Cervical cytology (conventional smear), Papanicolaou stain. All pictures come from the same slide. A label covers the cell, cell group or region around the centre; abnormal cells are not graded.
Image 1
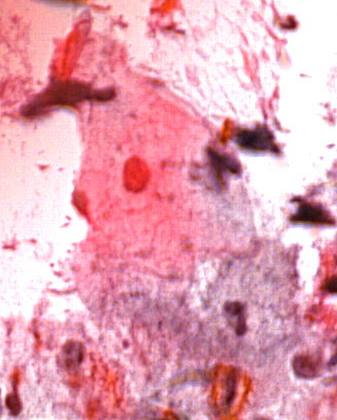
Classified as normal cells (NILM).
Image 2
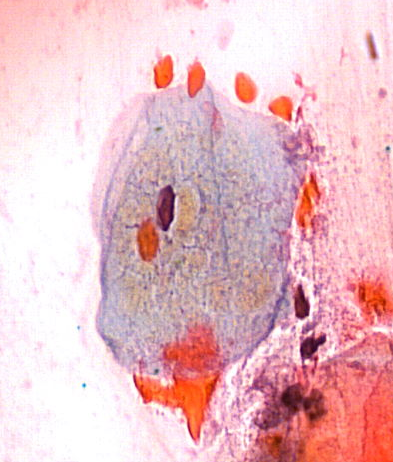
Classified as normal cells (NILM).
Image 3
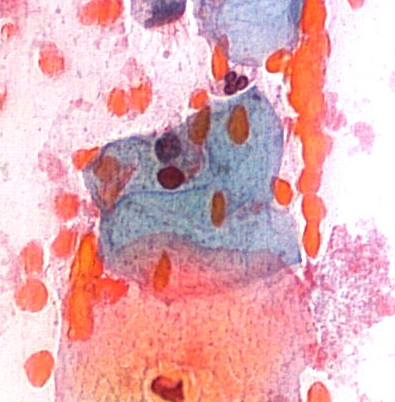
Classified as normal cells (NILM).
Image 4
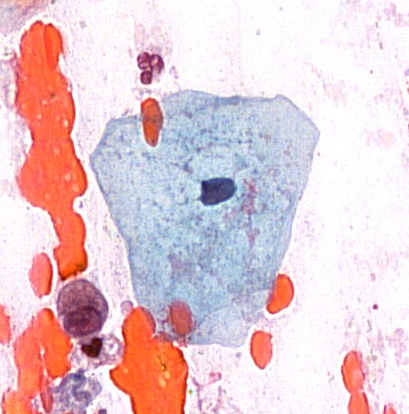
Read as normal cells (NILM).